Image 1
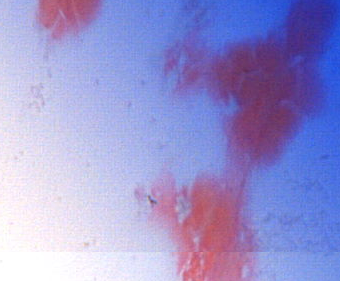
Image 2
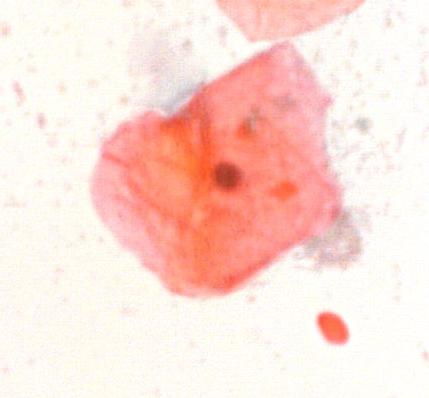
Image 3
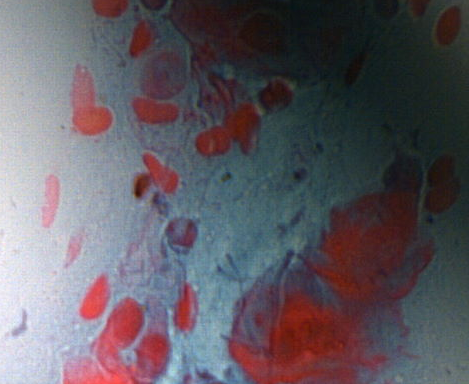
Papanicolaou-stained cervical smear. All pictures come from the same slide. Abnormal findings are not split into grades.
{"image_1": "not interpretable", "image_2": "normal cells (NILM)", "image_3": "normal cells (NILM)"}